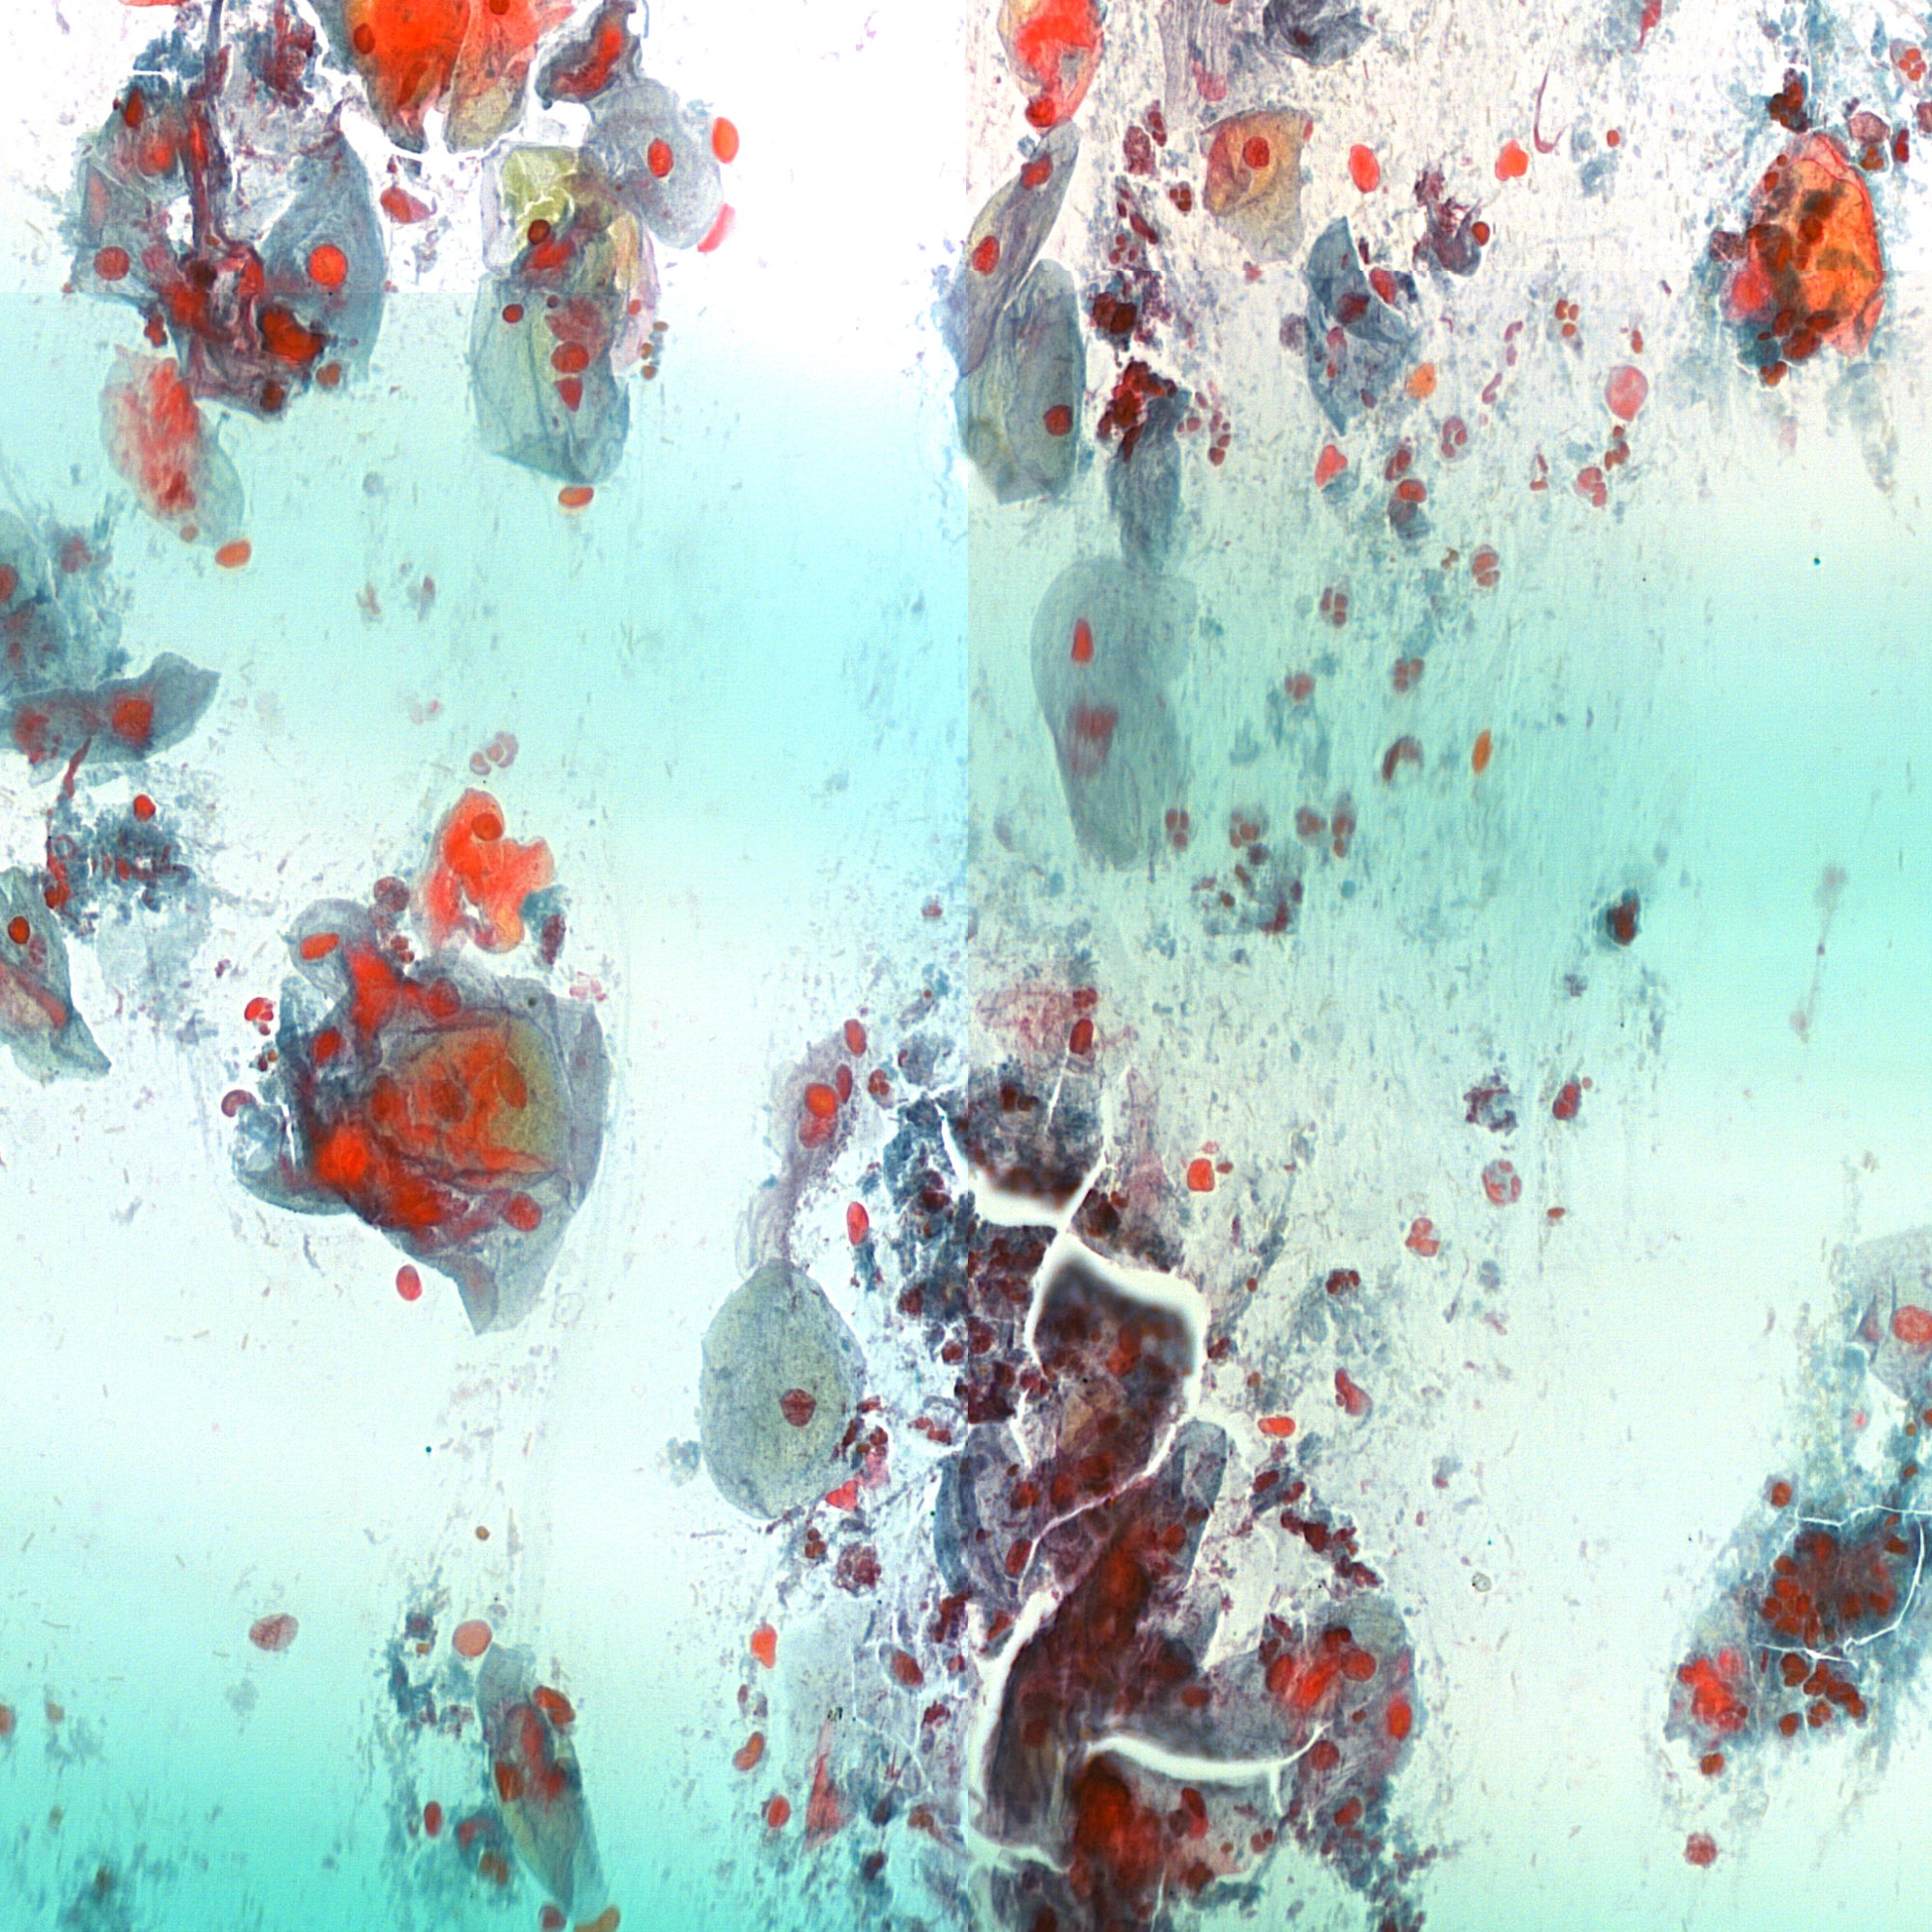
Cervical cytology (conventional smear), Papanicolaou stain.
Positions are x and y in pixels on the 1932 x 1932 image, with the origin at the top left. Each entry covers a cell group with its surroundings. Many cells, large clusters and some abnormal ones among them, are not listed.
Normal cells (NILM): x=1261, y=178; x=545, y=357; x=1017, y=373; x=43, y=973; x=785, y=1389